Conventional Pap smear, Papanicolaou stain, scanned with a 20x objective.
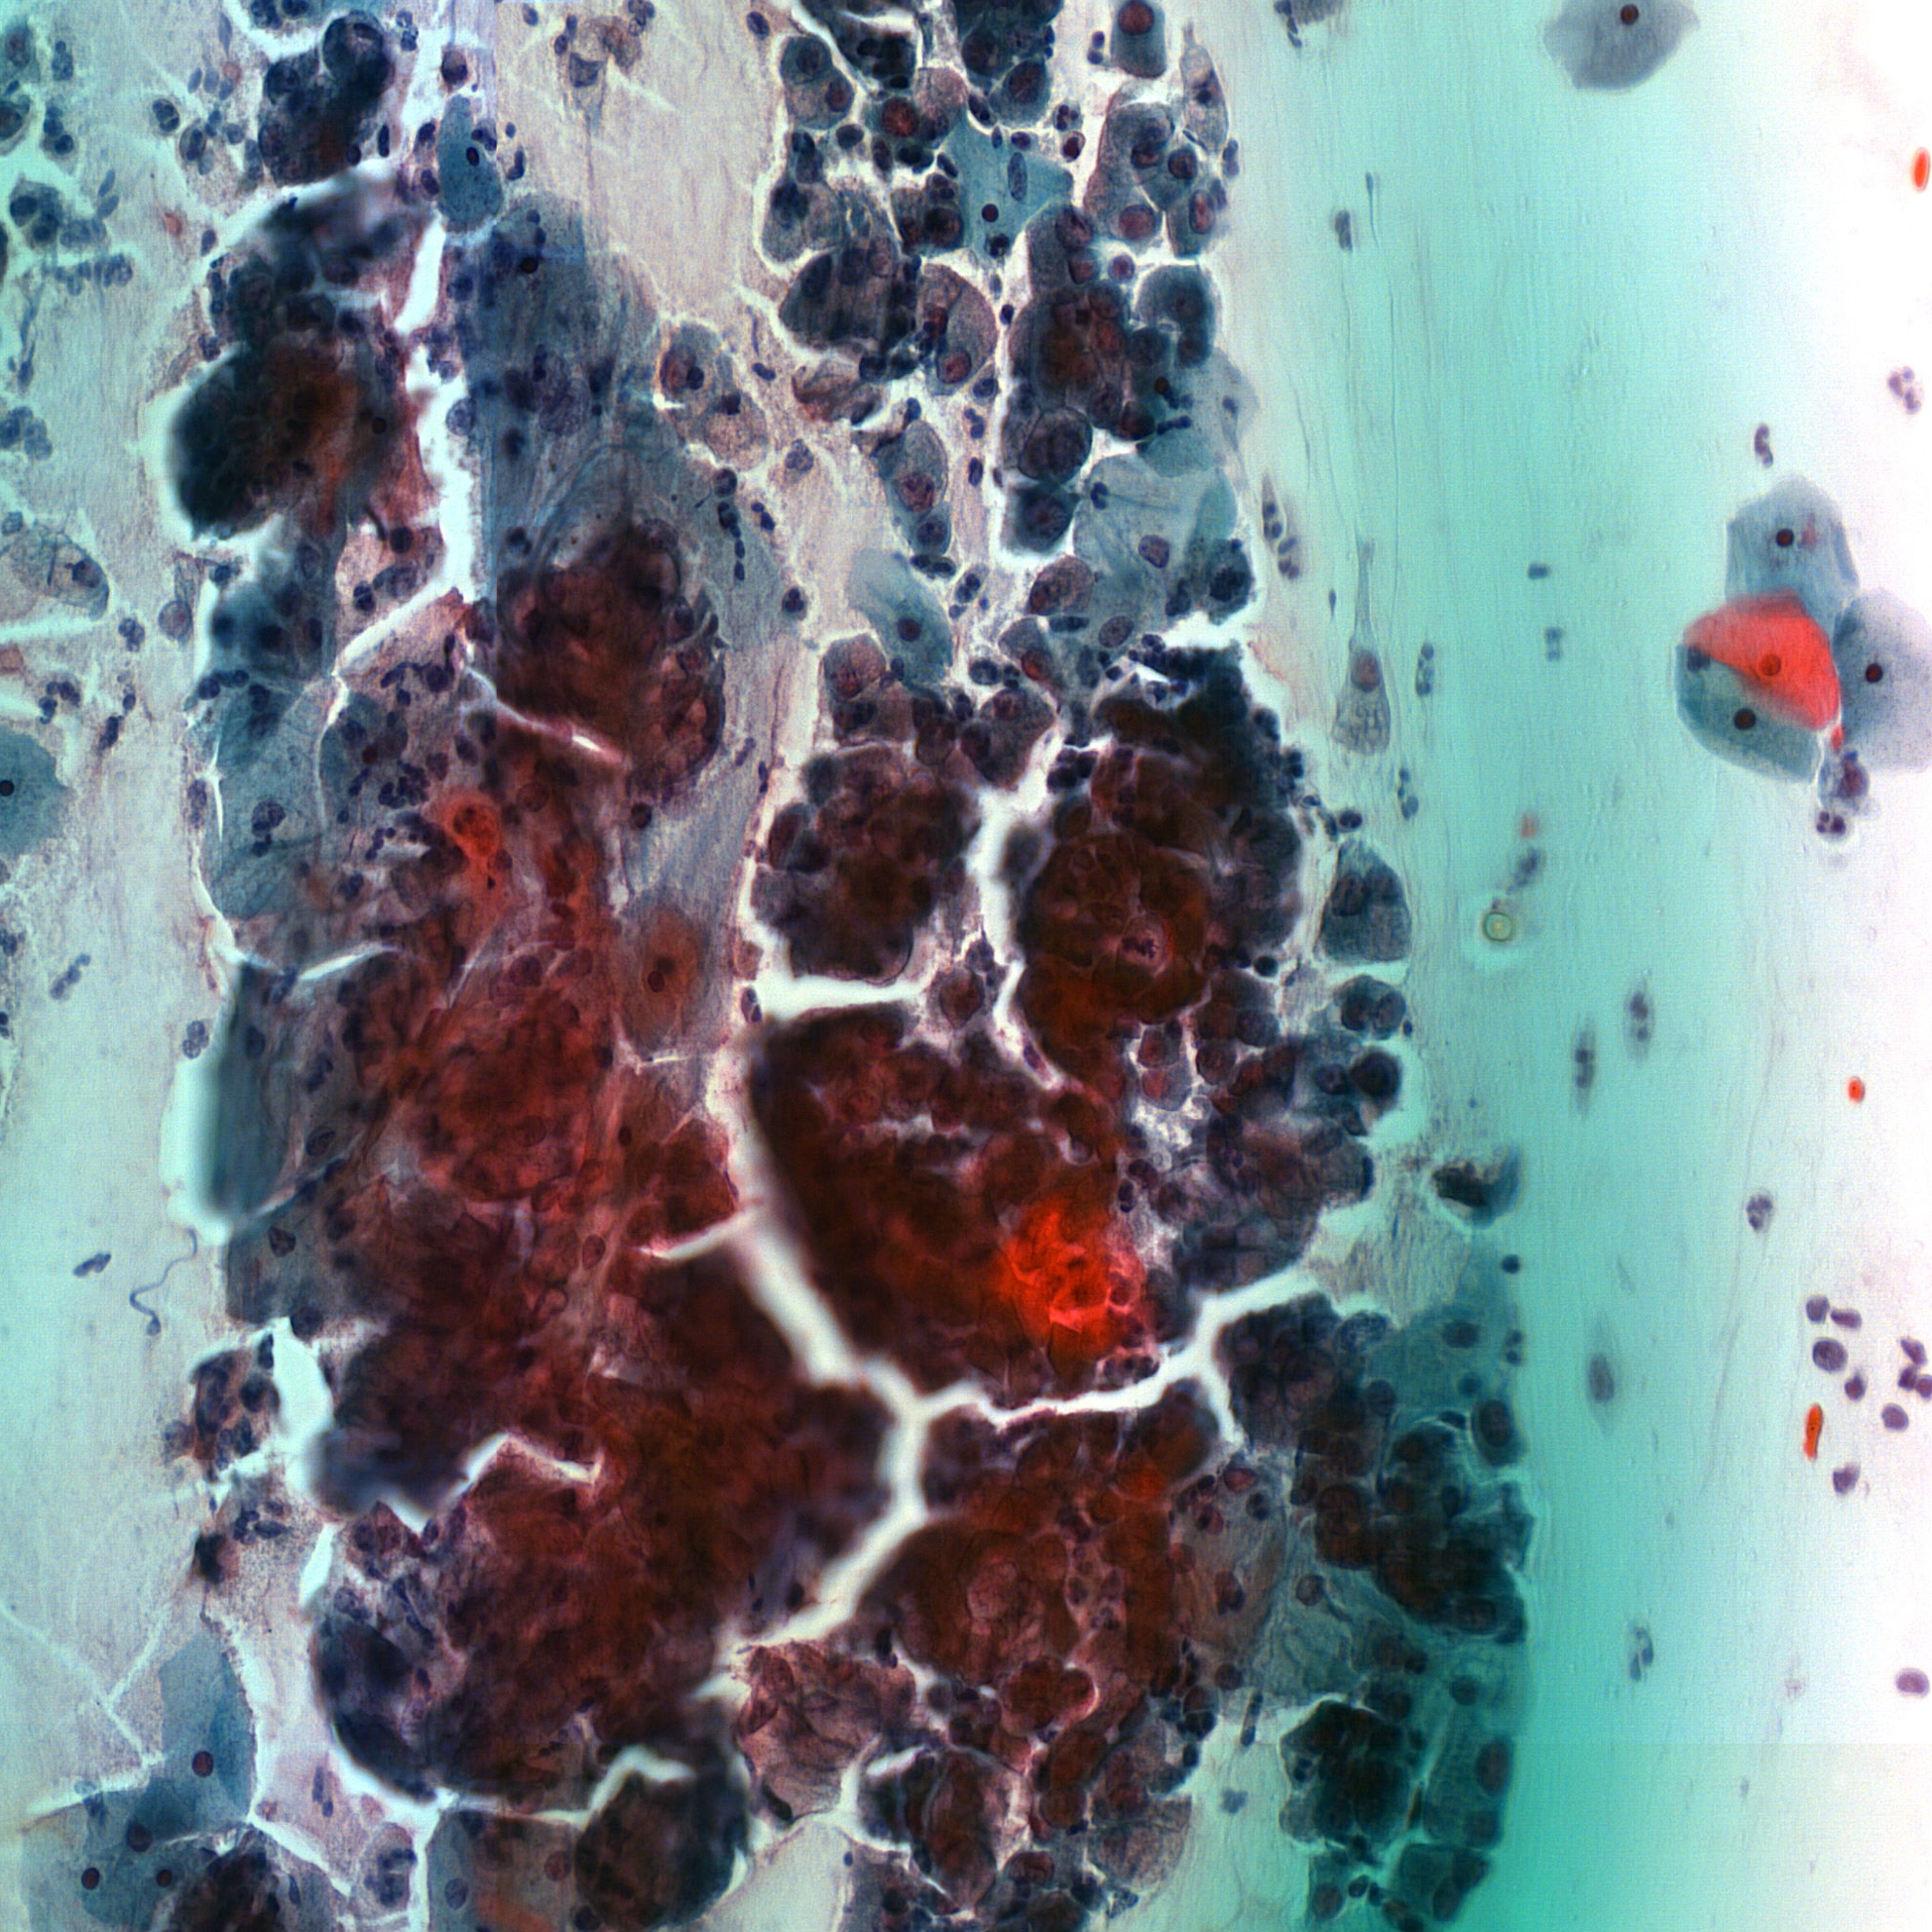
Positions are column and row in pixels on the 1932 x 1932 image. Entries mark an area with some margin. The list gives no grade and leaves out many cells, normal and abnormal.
1. Abnormal epithelial cells: column 984, row 189
2. Abnormal epithelial cells: column 897, row 323
3. Abnormal epithelial cells: column 1074, row 344
4. Normal cells (NILM): column 912, row 465
5. Normal cells (NILM): column 272, row 672
6. Normal cells (NILM): column 1745, row 731
7. Normal cells (NILM): column 254, row 873
8. Normal cells (NILM): column 1371, row 909
9. Normal cells (NILM): column 240, row 1100
10. Normal cells (NILM): column 1339, row 1908